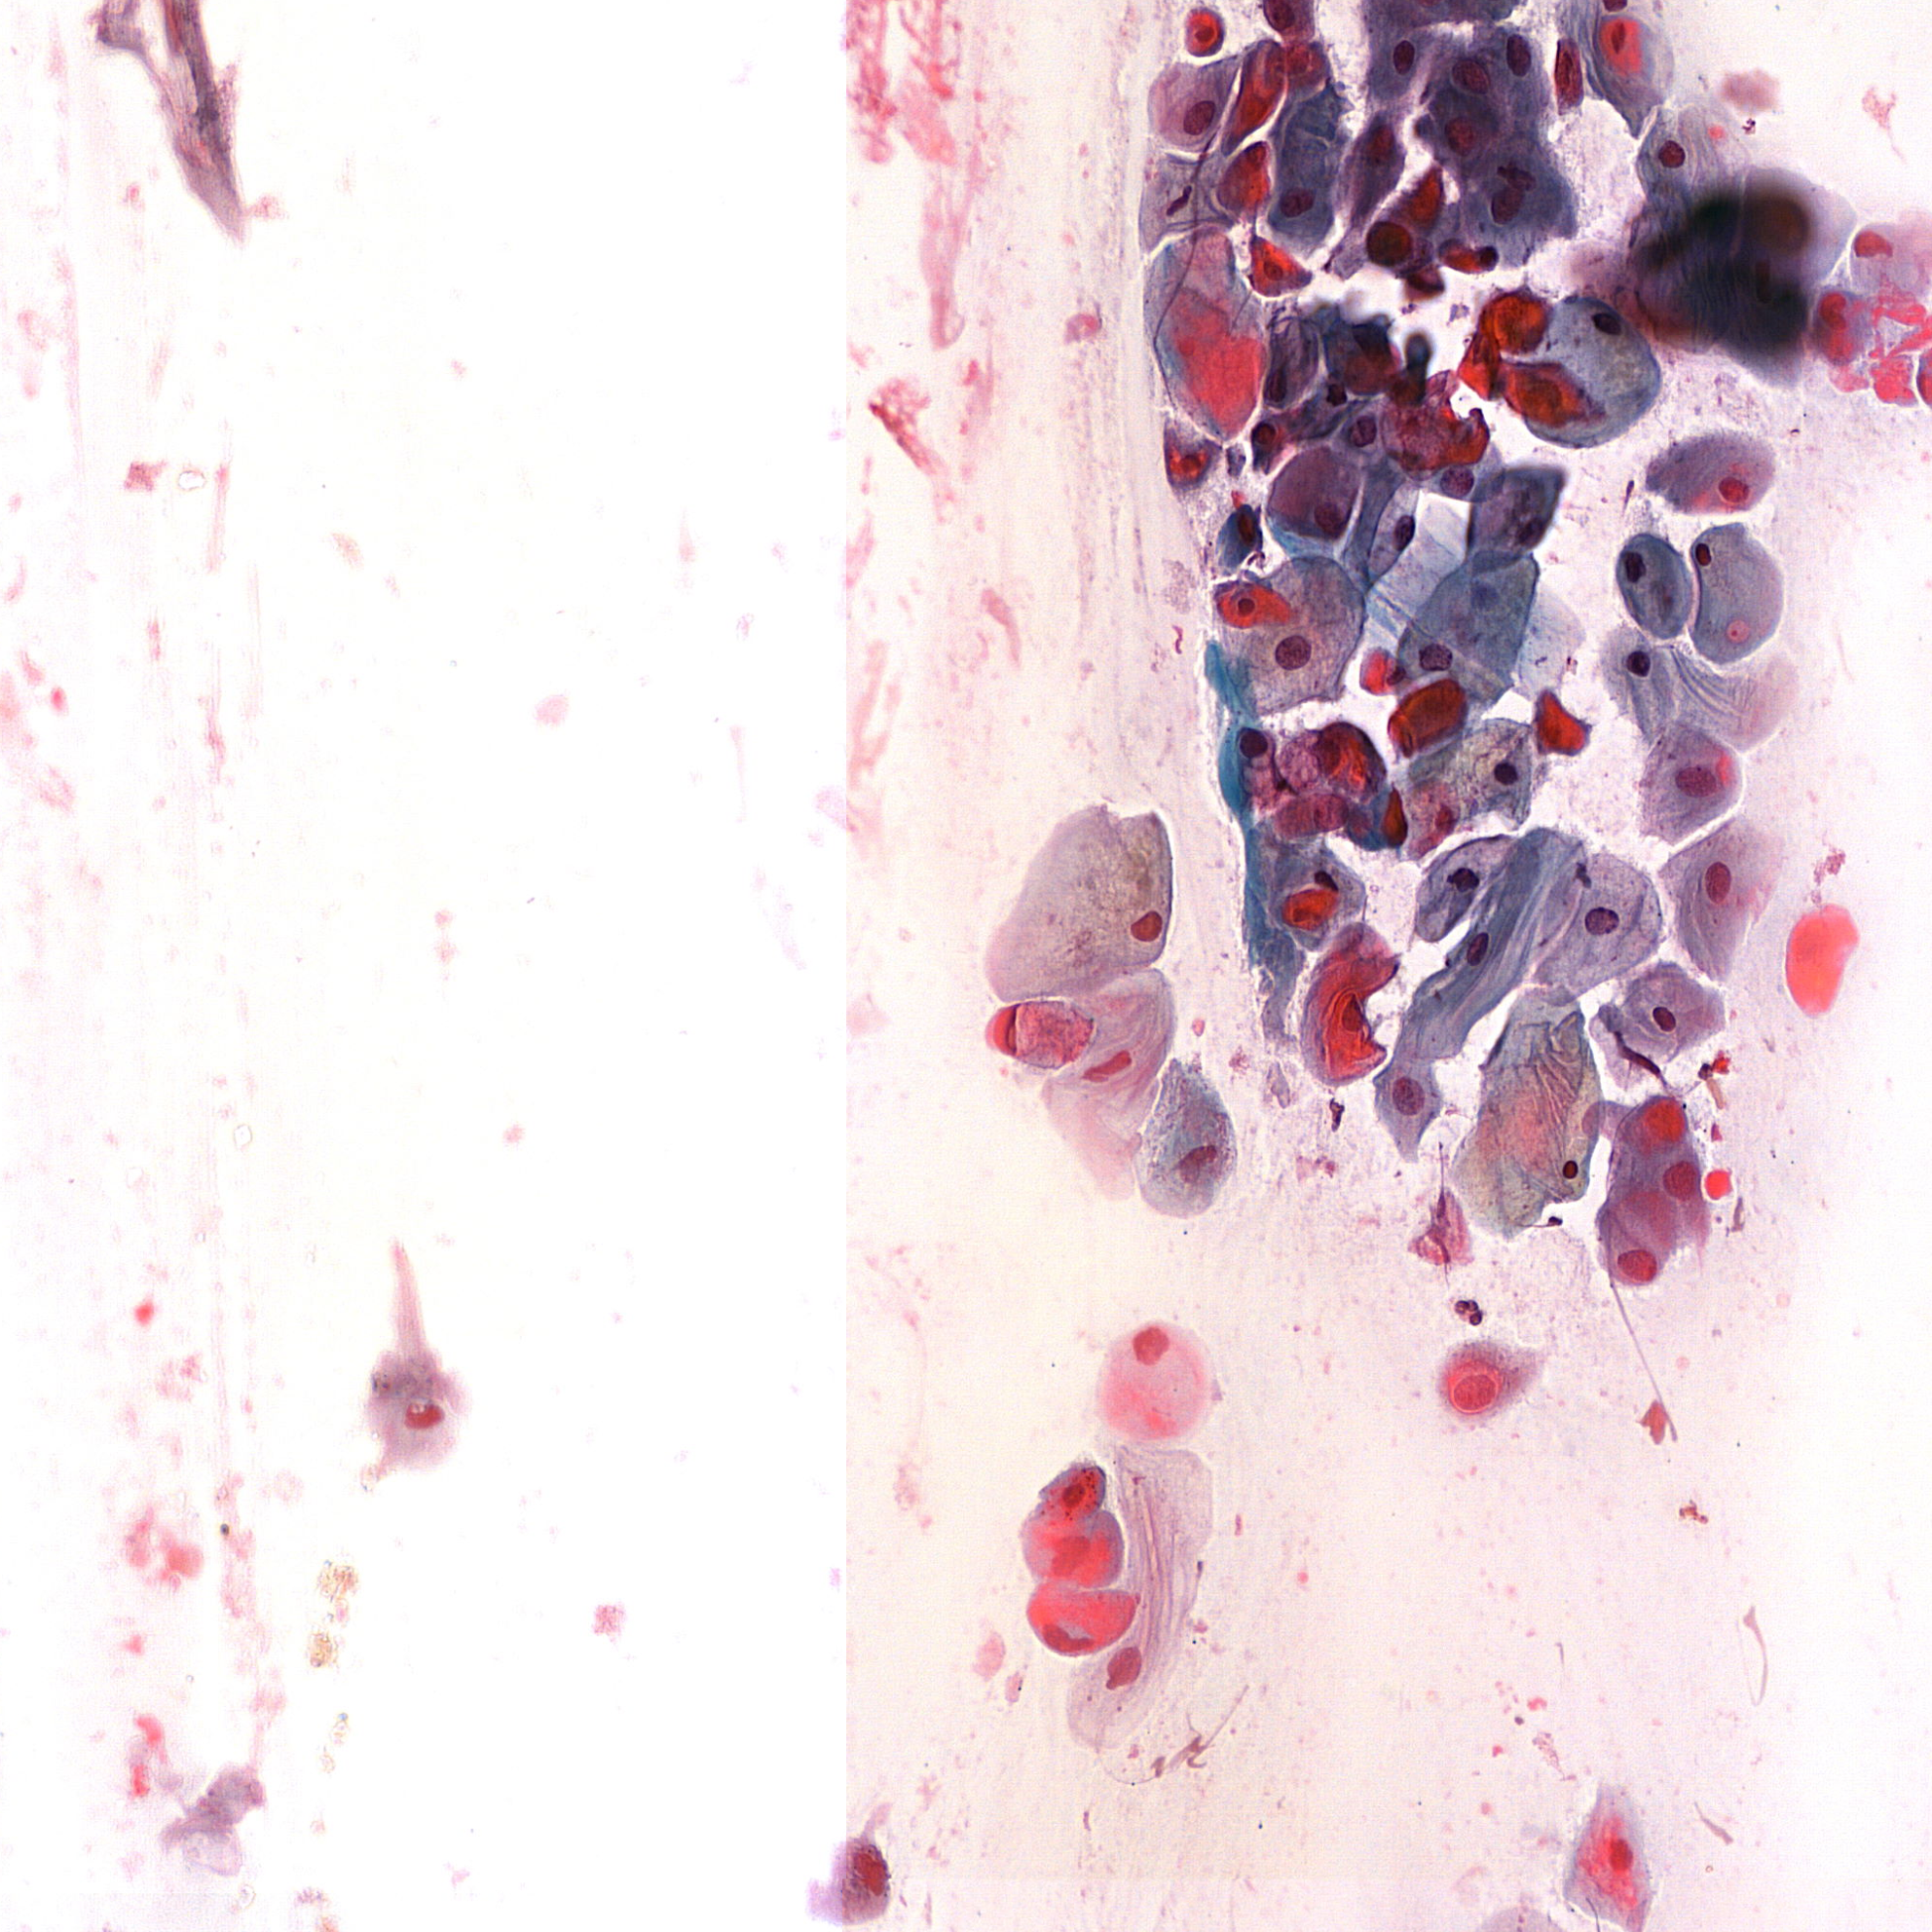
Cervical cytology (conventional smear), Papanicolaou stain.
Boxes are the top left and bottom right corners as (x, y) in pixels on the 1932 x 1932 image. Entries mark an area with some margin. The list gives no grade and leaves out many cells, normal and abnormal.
- (1524, 435), (1867, 744): normal cells (NILM)